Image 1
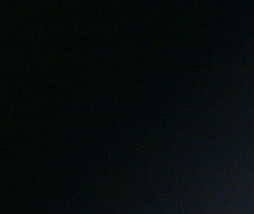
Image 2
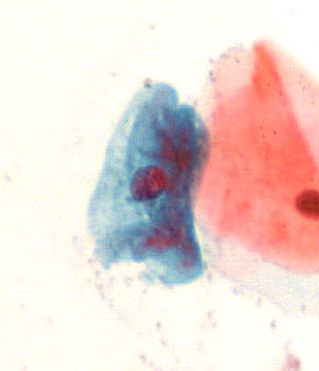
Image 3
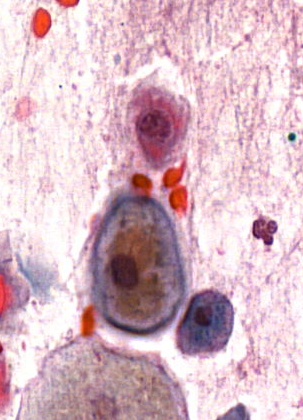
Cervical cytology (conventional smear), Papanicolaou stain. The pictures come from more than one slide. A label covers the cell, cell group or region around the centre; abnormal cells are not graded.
{"image_1": "not interpretable", "image_2": "normal cells (NILM)", "image_3": "normal cells (NILM)"}